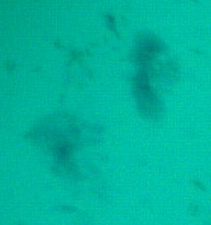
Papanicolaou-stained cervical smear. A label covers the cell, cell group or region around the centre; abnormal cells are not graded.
Not interpretable.